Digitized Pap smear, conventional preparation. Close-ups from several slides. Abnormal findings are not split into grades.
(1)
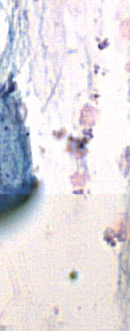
Screening result: not interpretable
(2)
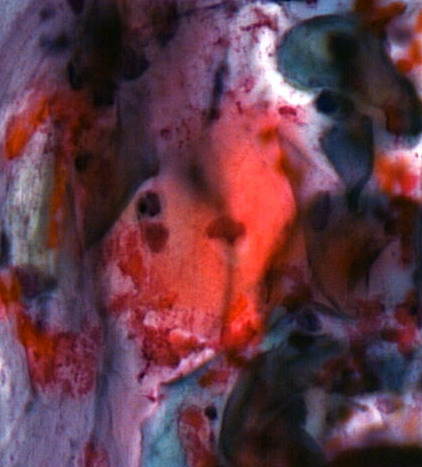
Screening result: normal, NILM
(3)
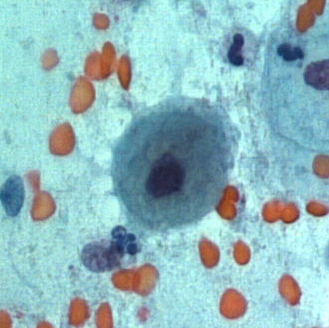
Screening result: normal, NILM
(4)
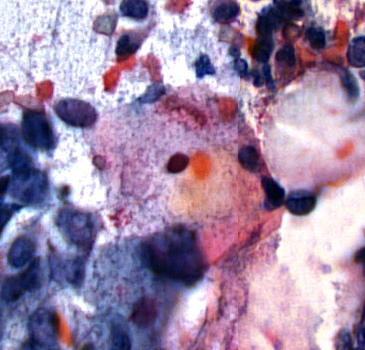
Screening result: normal, NILM
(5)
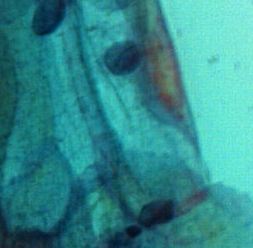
Screening result: not interpretable
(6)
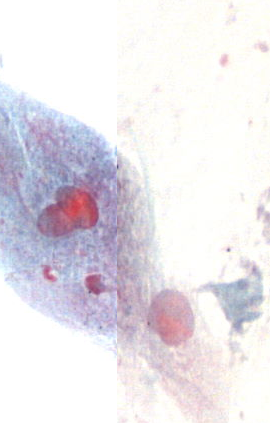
Screening result: epithelial cell abnormality